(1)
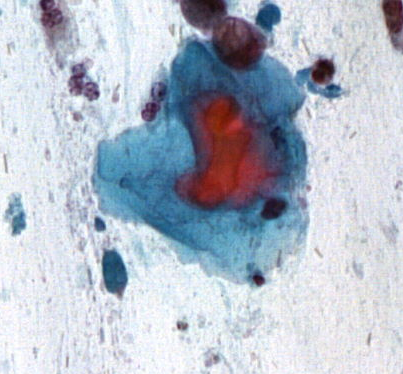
Digitized Pap smear, conventional preparation.
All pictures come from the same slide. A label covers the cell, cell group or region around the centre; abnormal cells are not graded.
Interpretation: negative for intraepithelial lesion or malignancy (NILM).
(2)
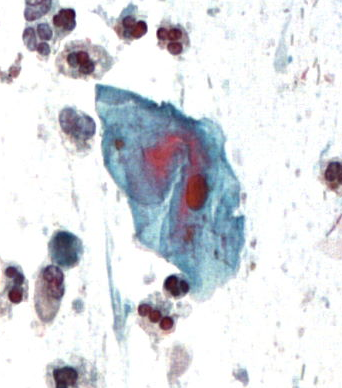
Negative for intraepithelial lesion or malignancy (NILM).